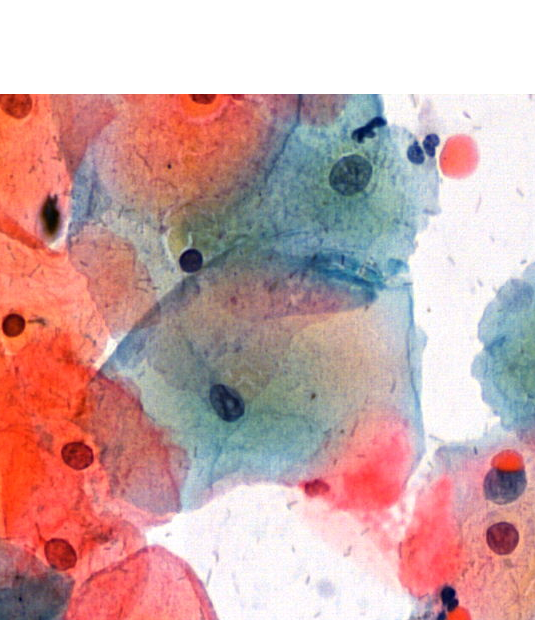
Cervical cytology (conventional smear), Papanicolaou stain.
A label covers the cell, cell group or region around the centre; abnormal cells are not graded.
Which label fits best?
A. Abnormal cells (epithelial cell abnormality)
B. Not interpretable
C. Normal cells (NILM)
C. Normal cells (NILM)